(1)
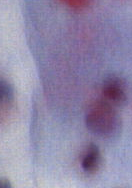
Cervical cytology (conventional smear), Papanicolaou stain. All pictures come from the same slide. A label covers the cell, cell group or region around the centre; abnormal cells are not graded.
Screening result: not interpretable
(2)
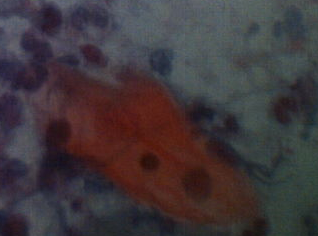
Screening result: not interpretable
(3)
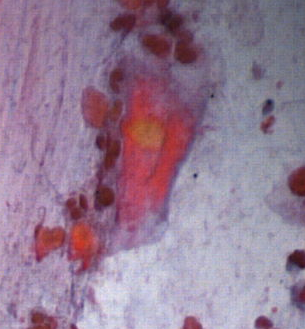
Screening result: not interpretable
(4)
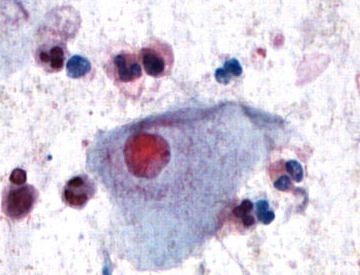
Screening result: abnormal cells (epithelial cell abnormality)